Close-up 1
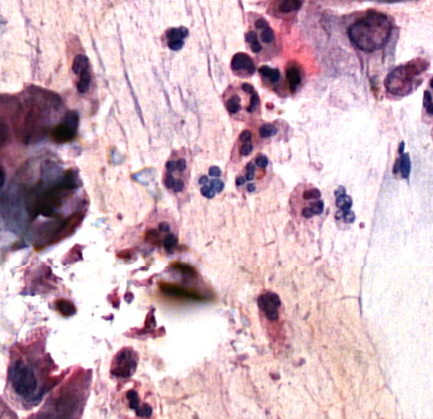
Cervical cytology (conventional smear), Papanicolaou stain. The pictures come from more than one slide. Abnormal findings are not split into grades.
{"screening_result": "not interpretable"}
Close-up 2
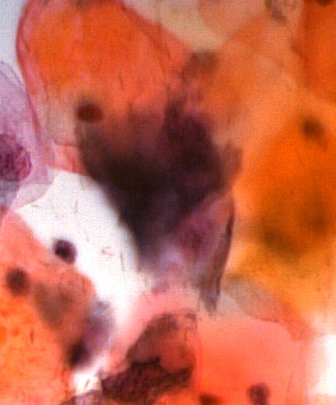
{"screening_result": "abnormal cells (epithelial cell abnormality)"}
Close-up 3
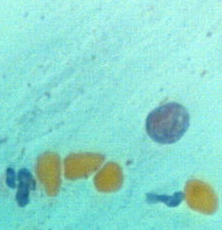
{"screening_result": "not interpretable"}